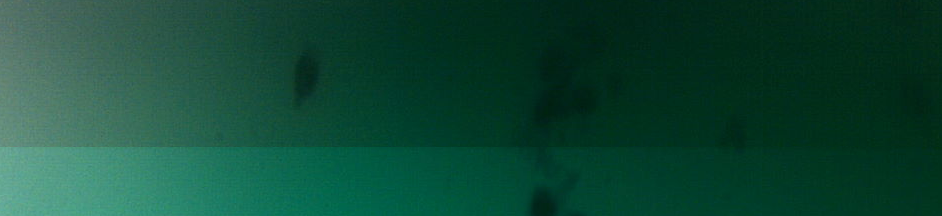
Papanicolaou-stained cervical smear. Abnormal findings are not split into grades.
Interpretation: unsuitable for assessment.